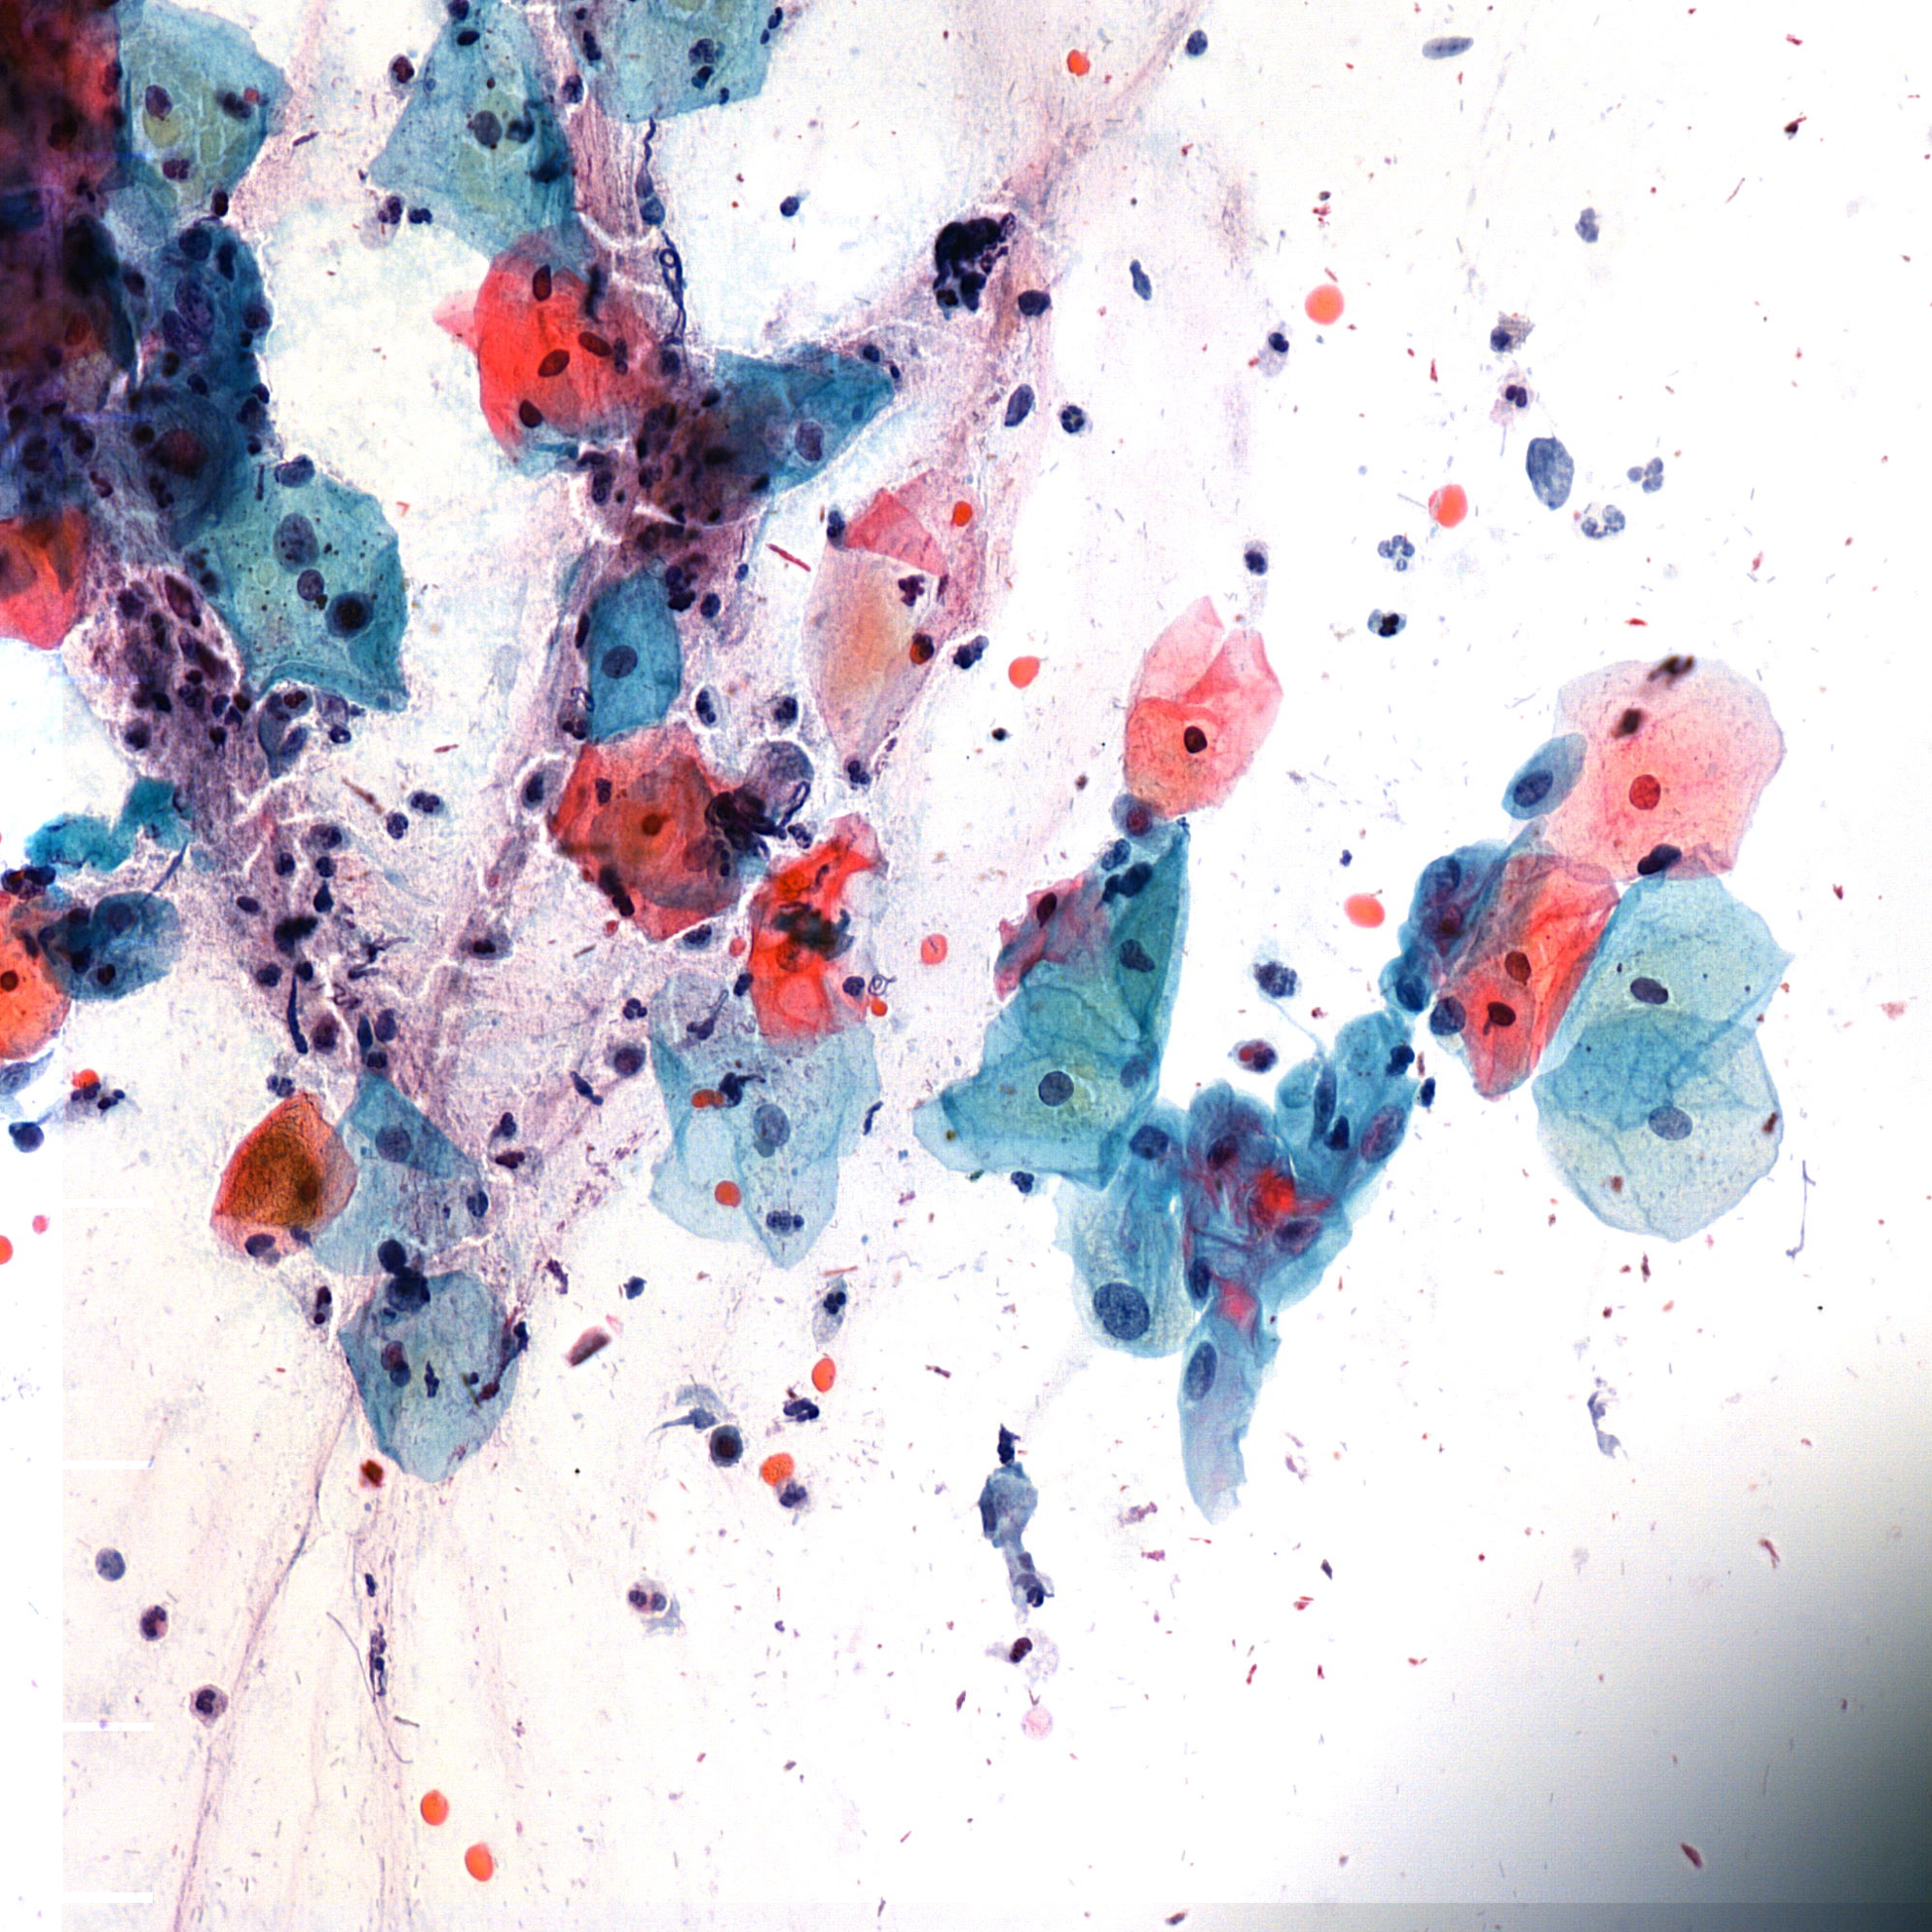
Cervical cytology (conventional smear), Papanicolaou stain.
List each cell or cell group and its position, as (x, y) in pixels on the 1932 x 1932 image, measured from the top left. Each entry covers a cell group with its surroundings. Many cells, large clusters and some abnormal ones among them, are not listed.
Normal, NILM at (488, 196)
Normal, NILM at (768, 1128)
Normal, NILM at (361, 1181)
Normal, NILM at (429, 1375)